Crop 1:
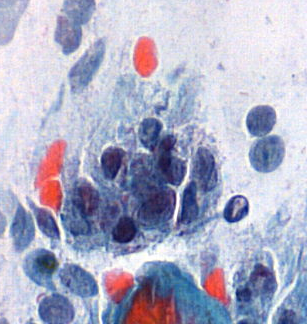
Cervical cytology (conventional smear), Papanicolaou stain.
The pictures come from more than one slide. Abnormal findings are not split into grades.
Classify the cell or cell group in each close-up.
Read as normal, NILM.
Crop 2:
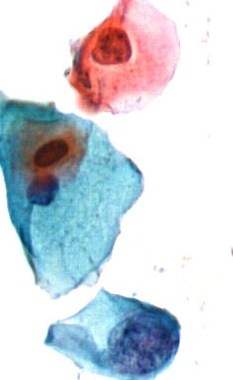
Seen here: epithelial cell abnormality.
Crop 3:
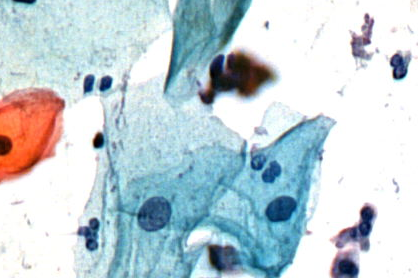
Read as normal, NILM.
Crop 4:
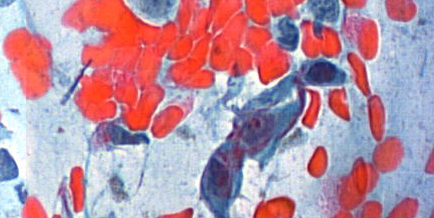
Seen here: normal, NILM.
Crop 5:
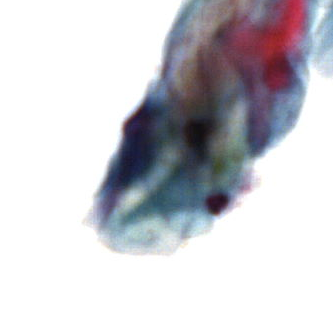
Not suitable for evaluation.
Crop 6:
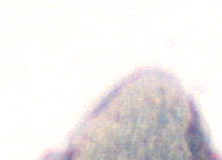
Classified as not suitable for evaluation.
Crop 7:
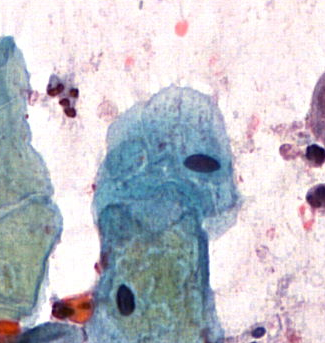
Interpretation: normal, NILM.
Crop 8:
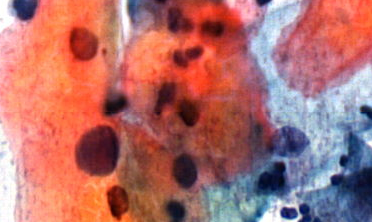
Read as not suitable for evaluation.